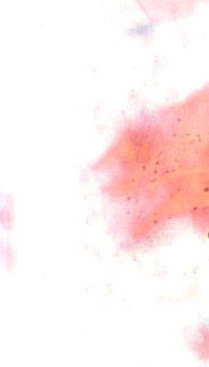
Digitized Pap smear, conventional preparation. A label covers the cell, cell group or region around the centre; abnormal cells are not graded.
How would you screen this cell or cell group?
Classified as unsuitable for assessment.